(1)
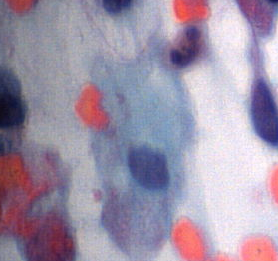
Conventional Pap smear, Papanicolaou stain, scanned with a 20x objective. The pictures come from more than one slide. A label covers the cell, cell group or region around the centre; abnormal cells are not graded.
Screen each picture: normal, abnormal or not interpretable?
Read as no epithelial abnormality (NILM).
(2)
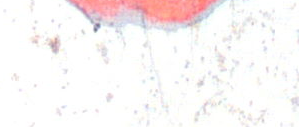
Read as not suitable for evaluation.
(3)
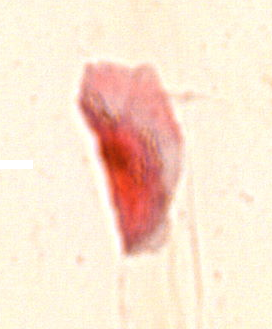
Not suitable for evaluation.
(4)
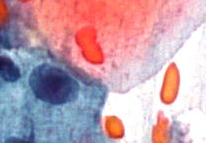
Seen here: abnormal epithelial cells.